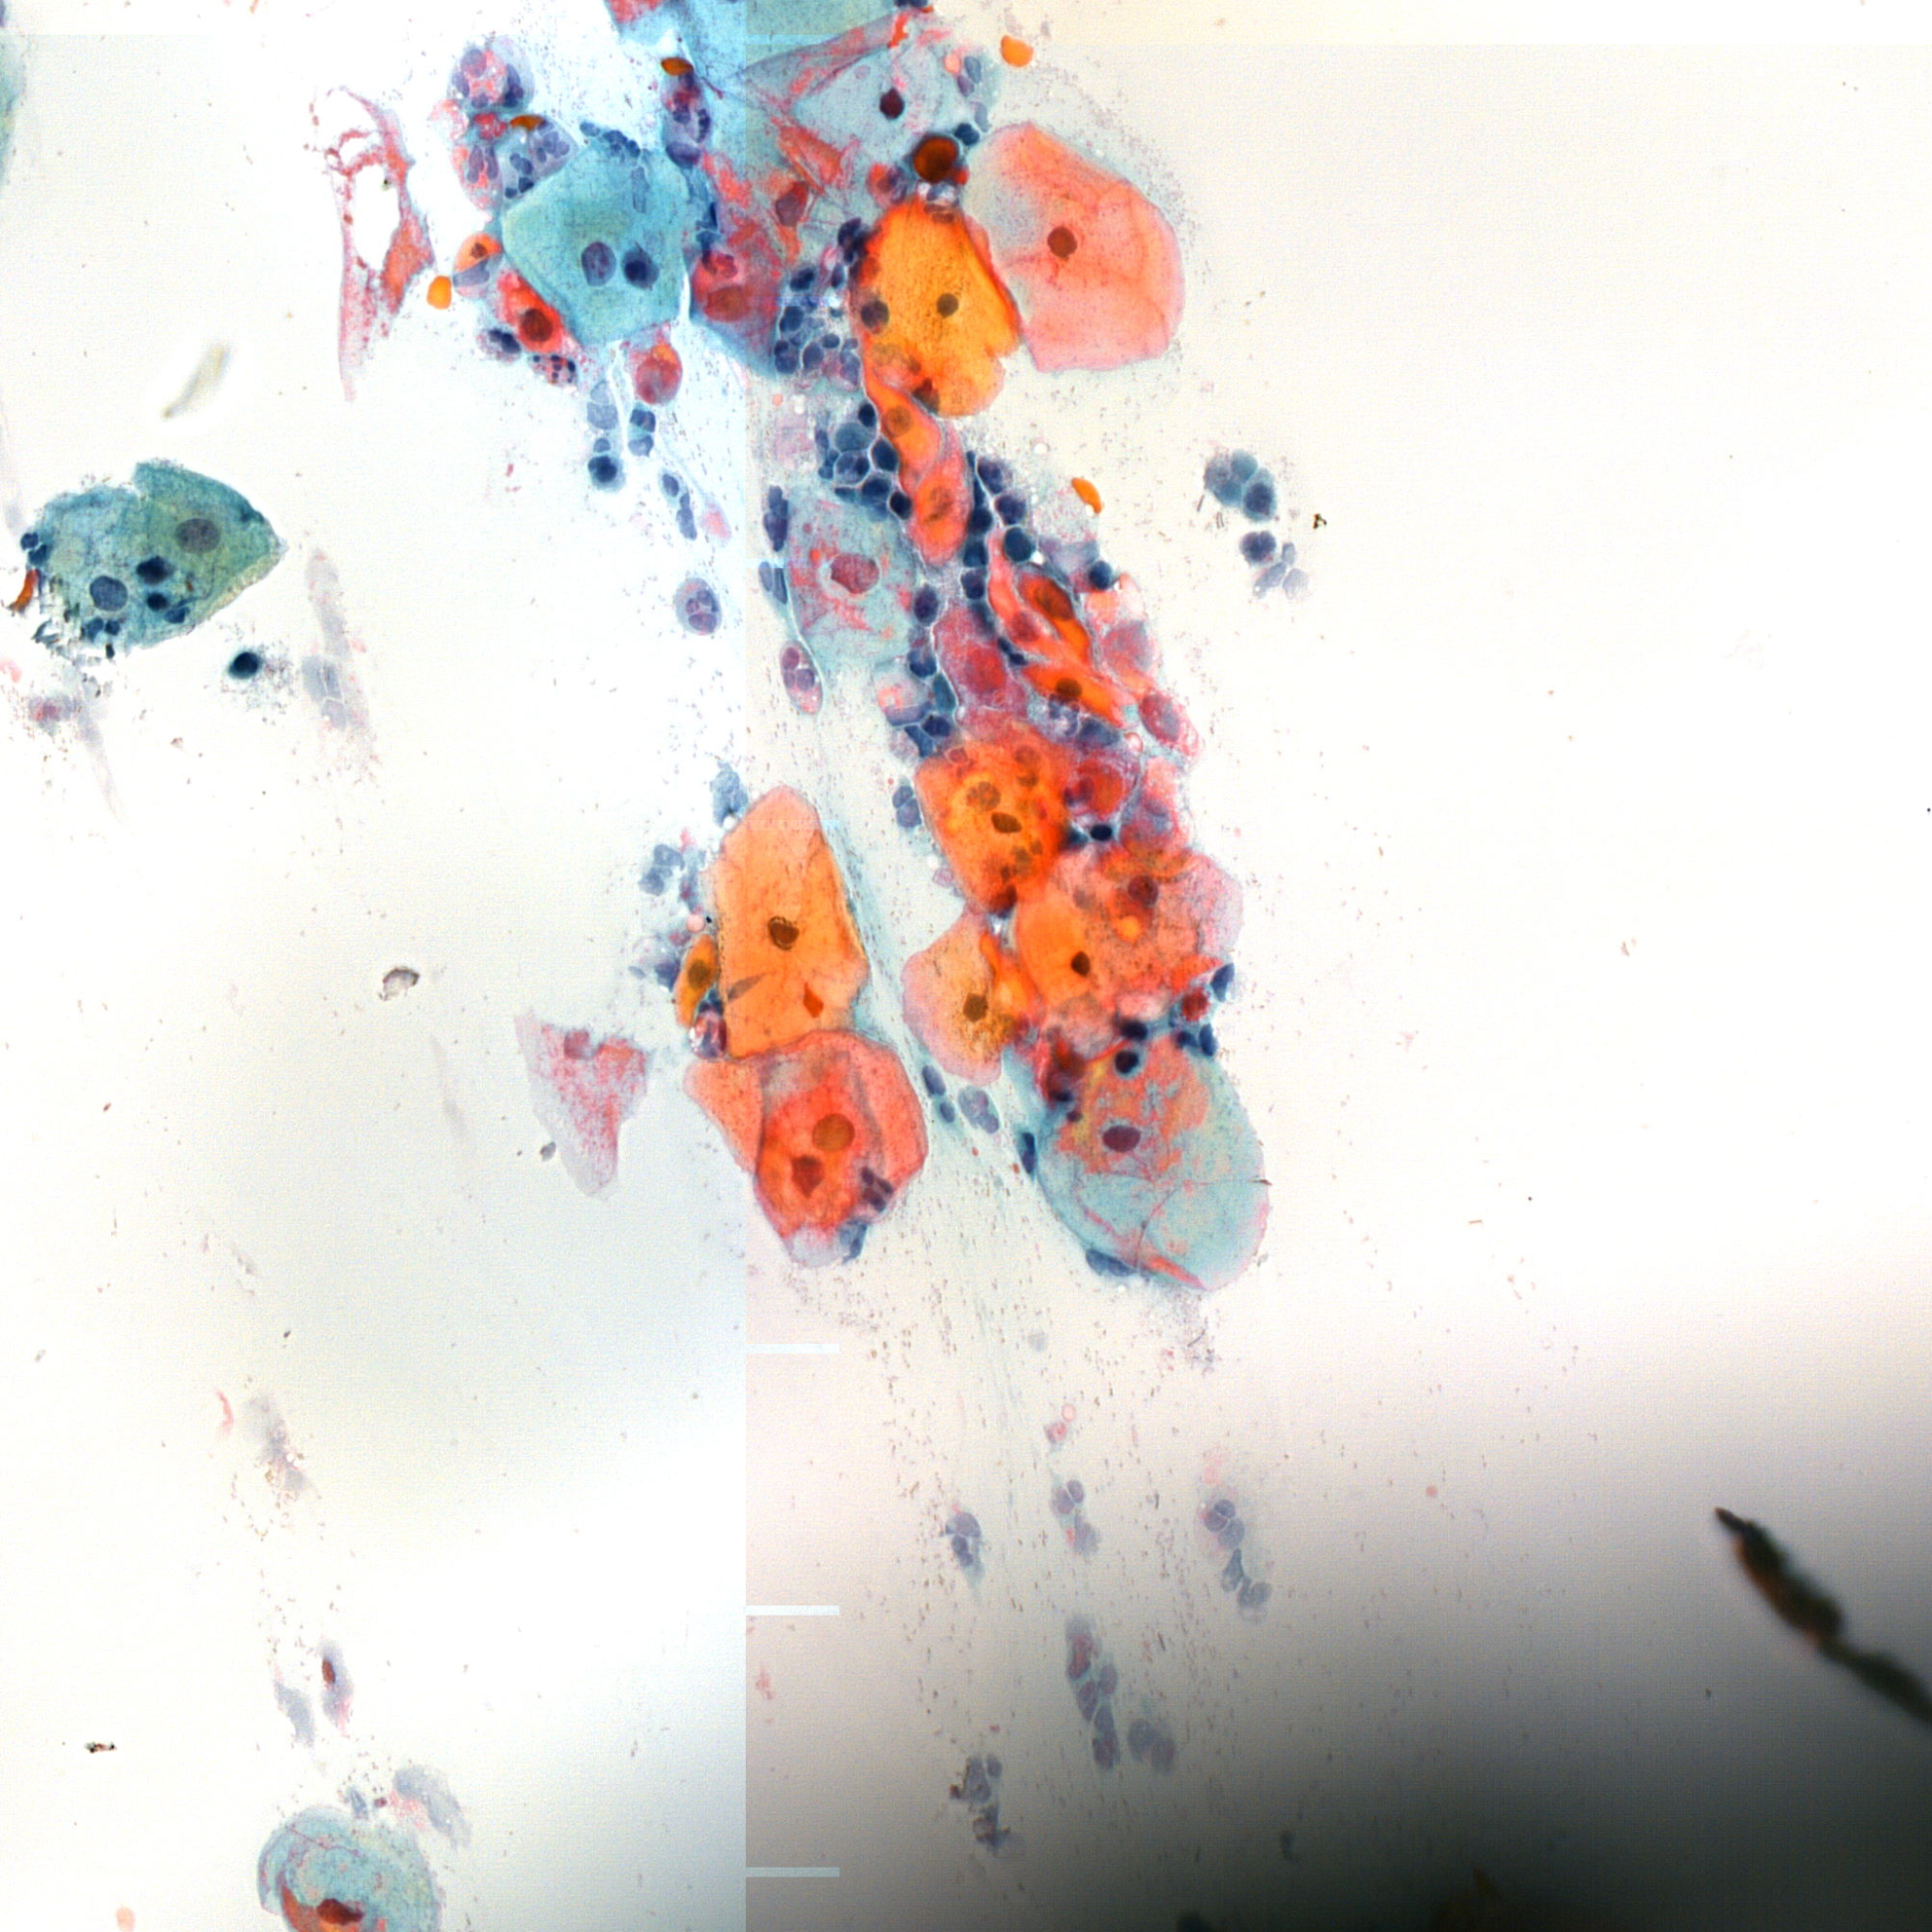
Digitized Pap smear, conventional preparation.
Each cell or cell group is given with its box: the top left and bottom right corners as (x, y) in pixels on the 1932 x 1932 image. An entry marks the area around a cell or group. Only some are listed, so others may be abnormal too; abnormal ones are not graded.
- (0, 377), (349, 739): normal, NILM
- (898, 487), (1236, 798): abnormal epithelial cells